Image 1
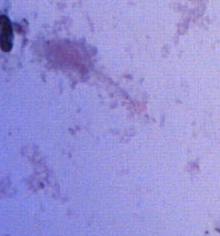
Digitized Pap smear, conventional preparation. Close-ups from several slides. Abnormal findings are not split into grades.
Classified as unsuitable for assessment.
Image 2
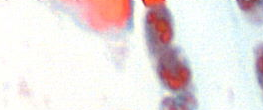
Classified as unsuitable for assessment.
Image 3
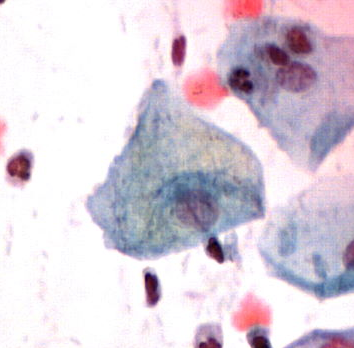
Negative for intraepithelial lesion or malignancy (NILM).
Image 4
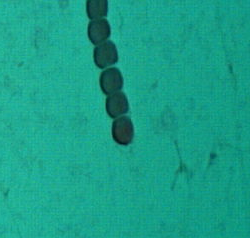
Seen here: unsuitable for assessment.